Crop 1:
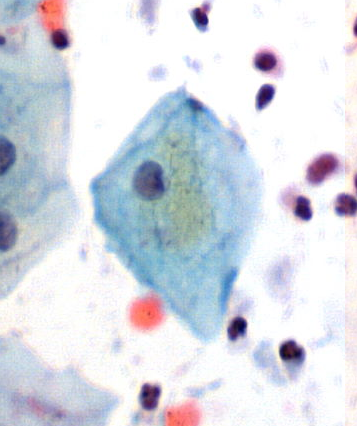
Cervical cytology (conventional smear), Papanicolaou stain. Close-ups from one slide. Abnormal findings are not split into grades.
Screening result: no epithelial abnormality (NILM)
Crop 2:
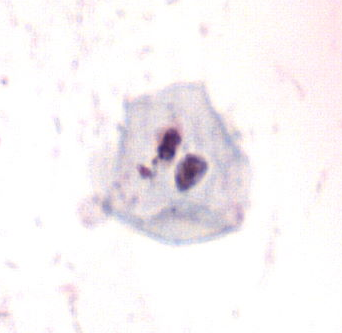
Screening result: no epithelial abnormality (NILM)
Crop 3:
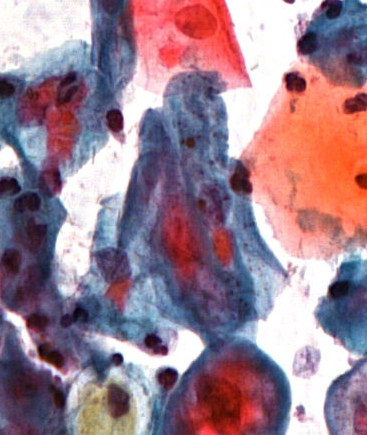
Screening result: epithelial cell abnormality
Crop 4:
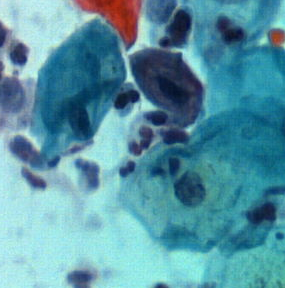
Screening result: no epithelial abnormality (NILM)
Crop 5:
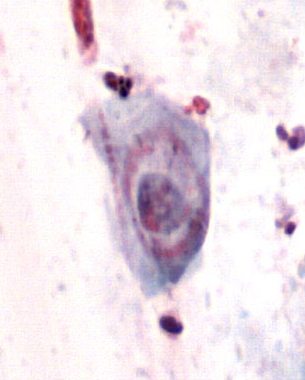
Screening result: epithelial cell abnormality
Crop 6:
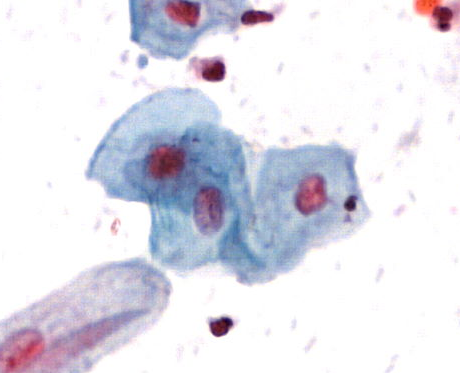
Screening result: no epithelial abnormality (NILM)
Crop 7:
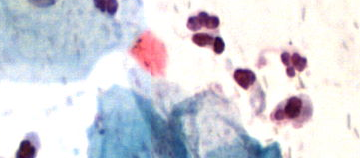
Screening result: not suitable for evaluation
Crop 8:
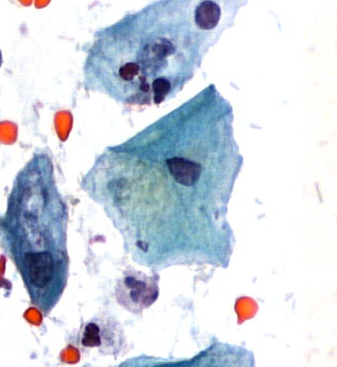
Screening result: epithelial cell abnormality